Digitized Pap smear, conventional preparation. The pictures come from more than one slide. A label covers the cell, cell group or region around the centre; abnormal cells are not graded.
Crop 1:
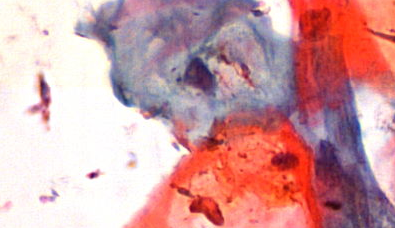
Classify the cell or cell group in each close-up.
Interpretation: no epithelial abnormality (NILM).
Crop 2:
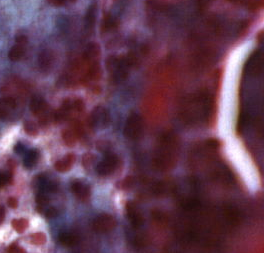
Unsuitable for assessment.
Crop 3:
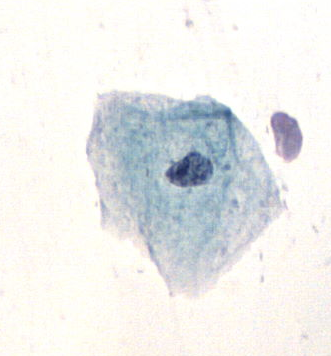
Classified as no epithelial abnormality (NILM).
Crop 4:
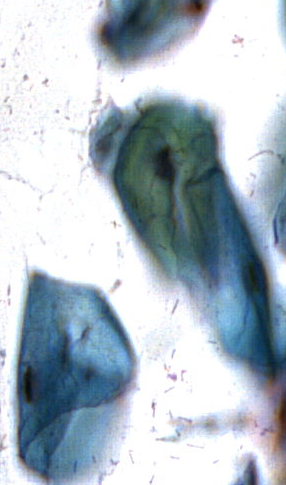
Unsuitable for assessment.
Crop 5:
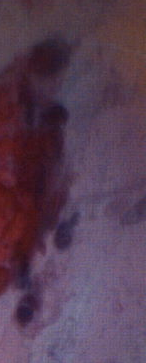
Seen here: unsuitable for assessment.